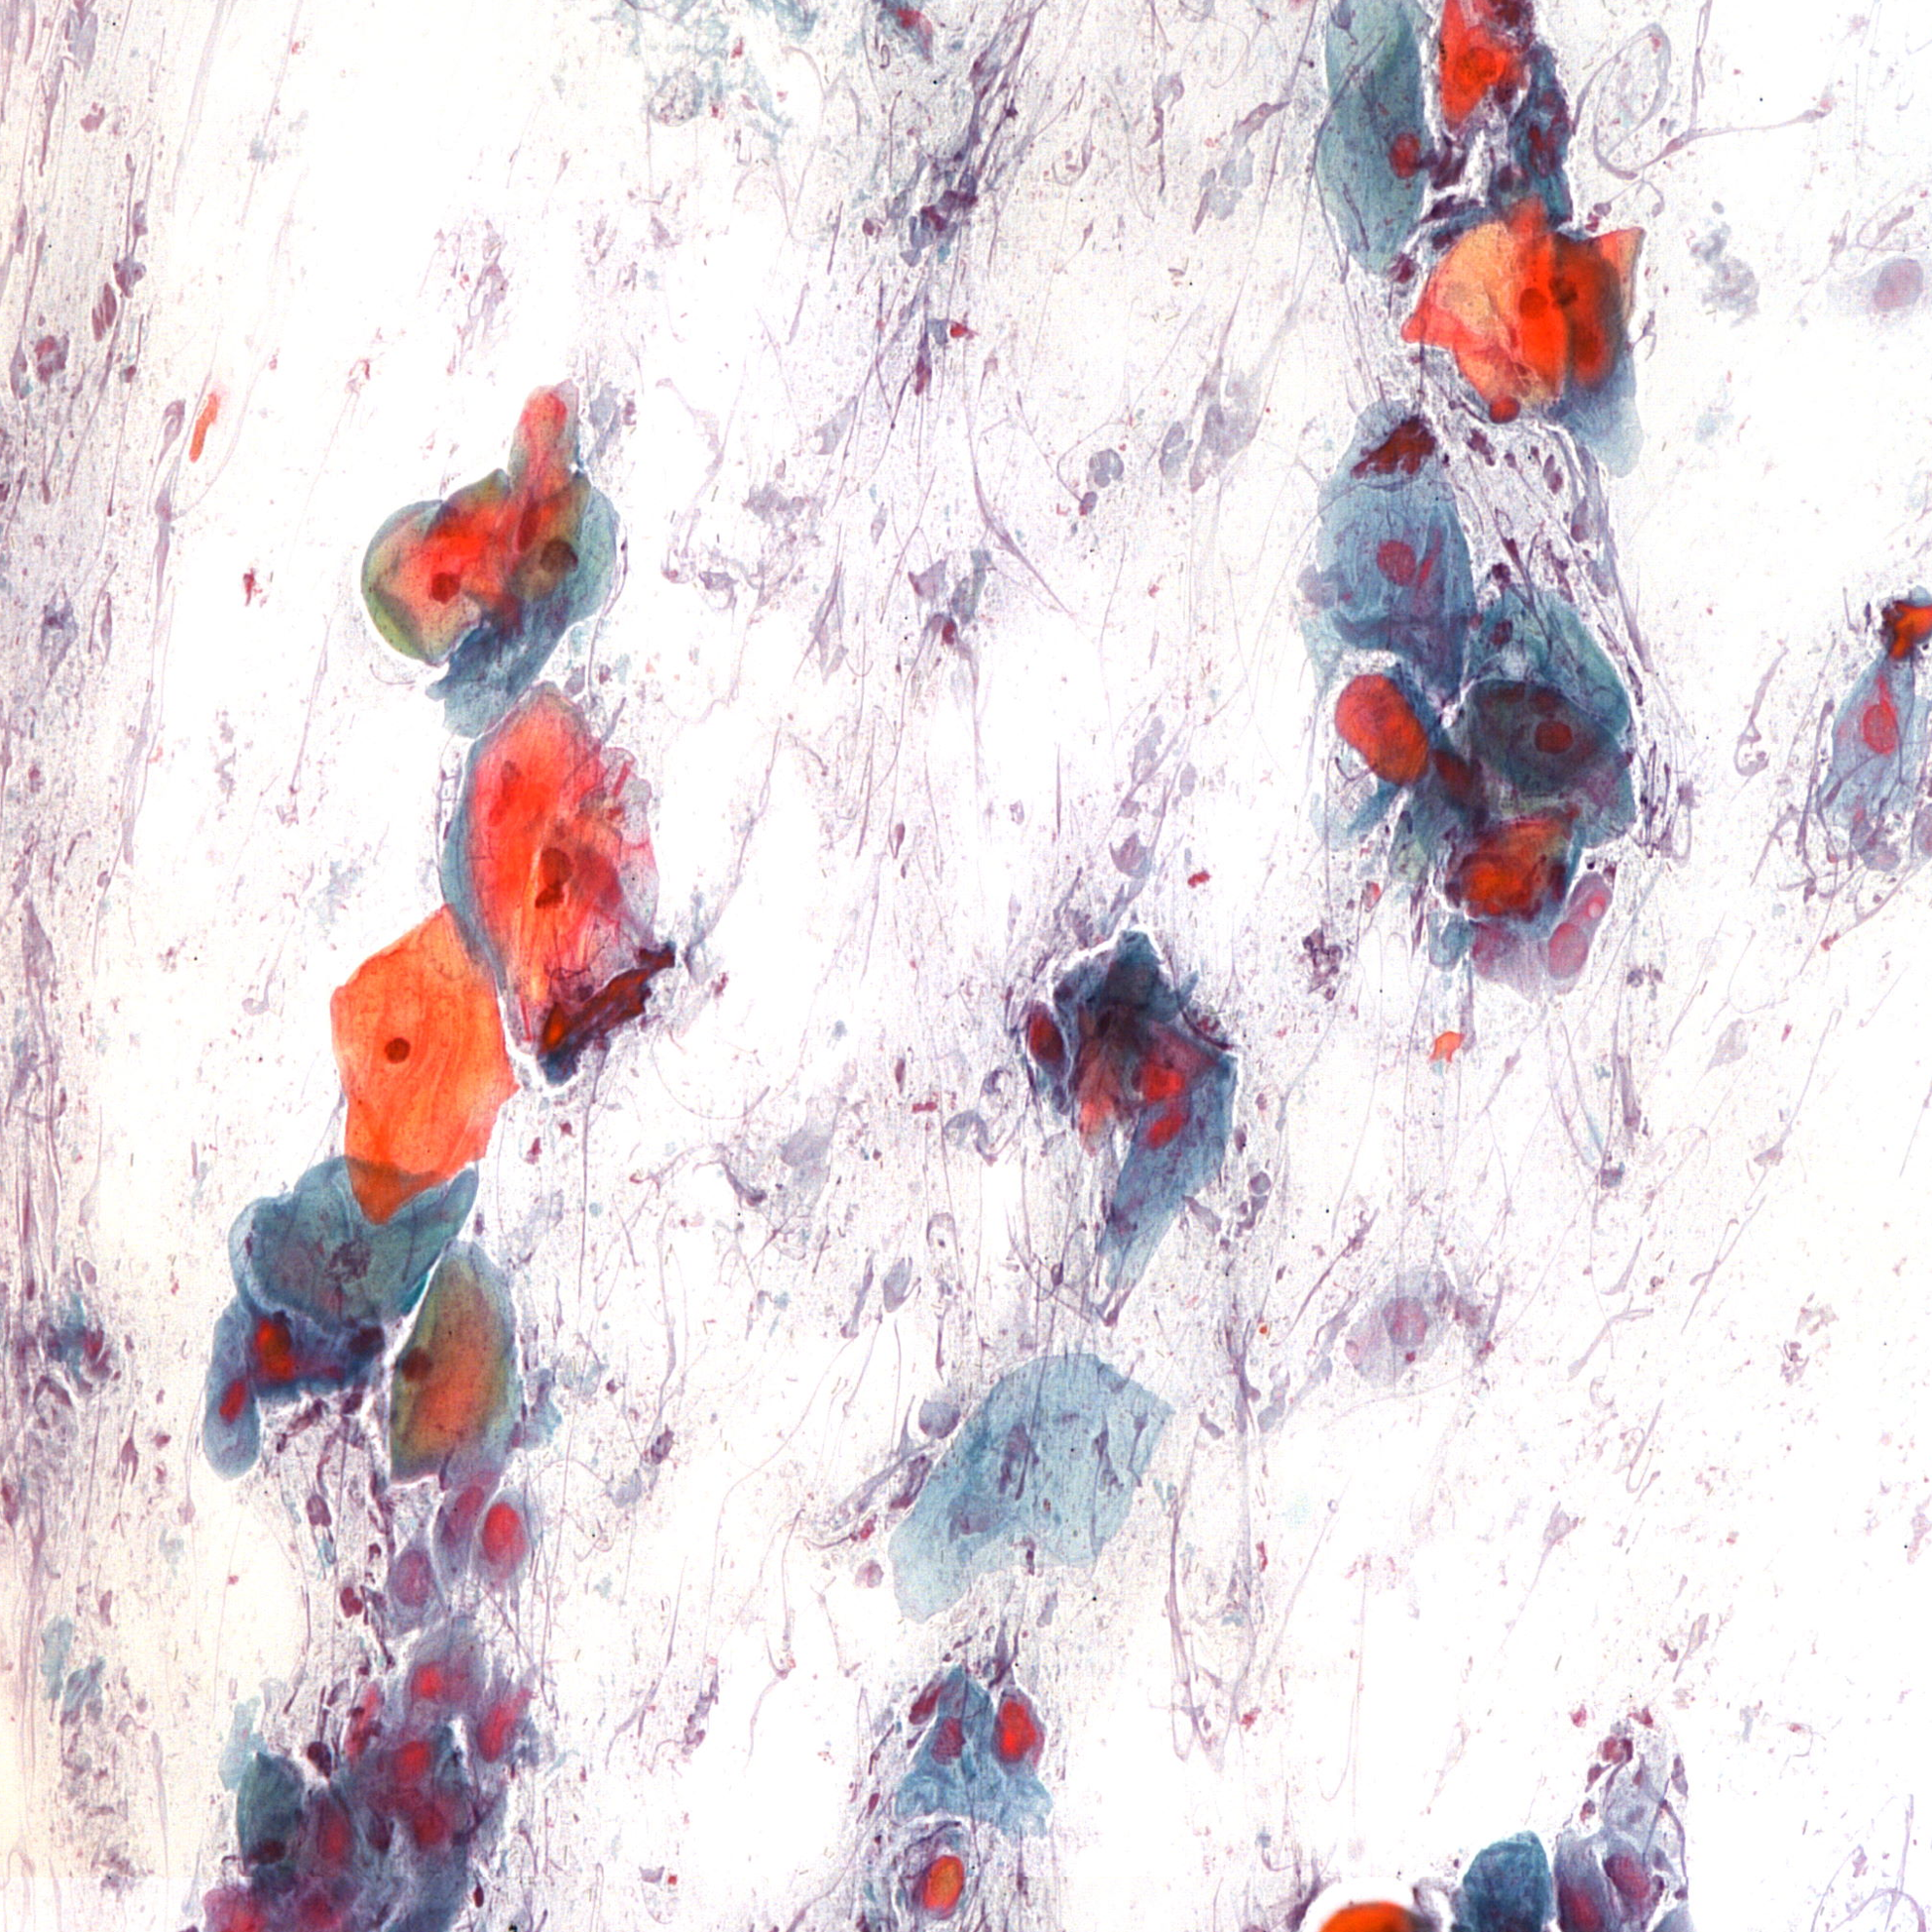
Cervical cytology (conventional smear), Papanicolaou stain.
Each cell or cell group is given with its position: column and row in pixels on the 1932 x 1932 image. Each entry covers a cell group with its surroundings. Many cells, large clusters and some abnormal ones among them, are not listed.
Normal cells (NILM): column 1377, row 181; column 1886, row 732